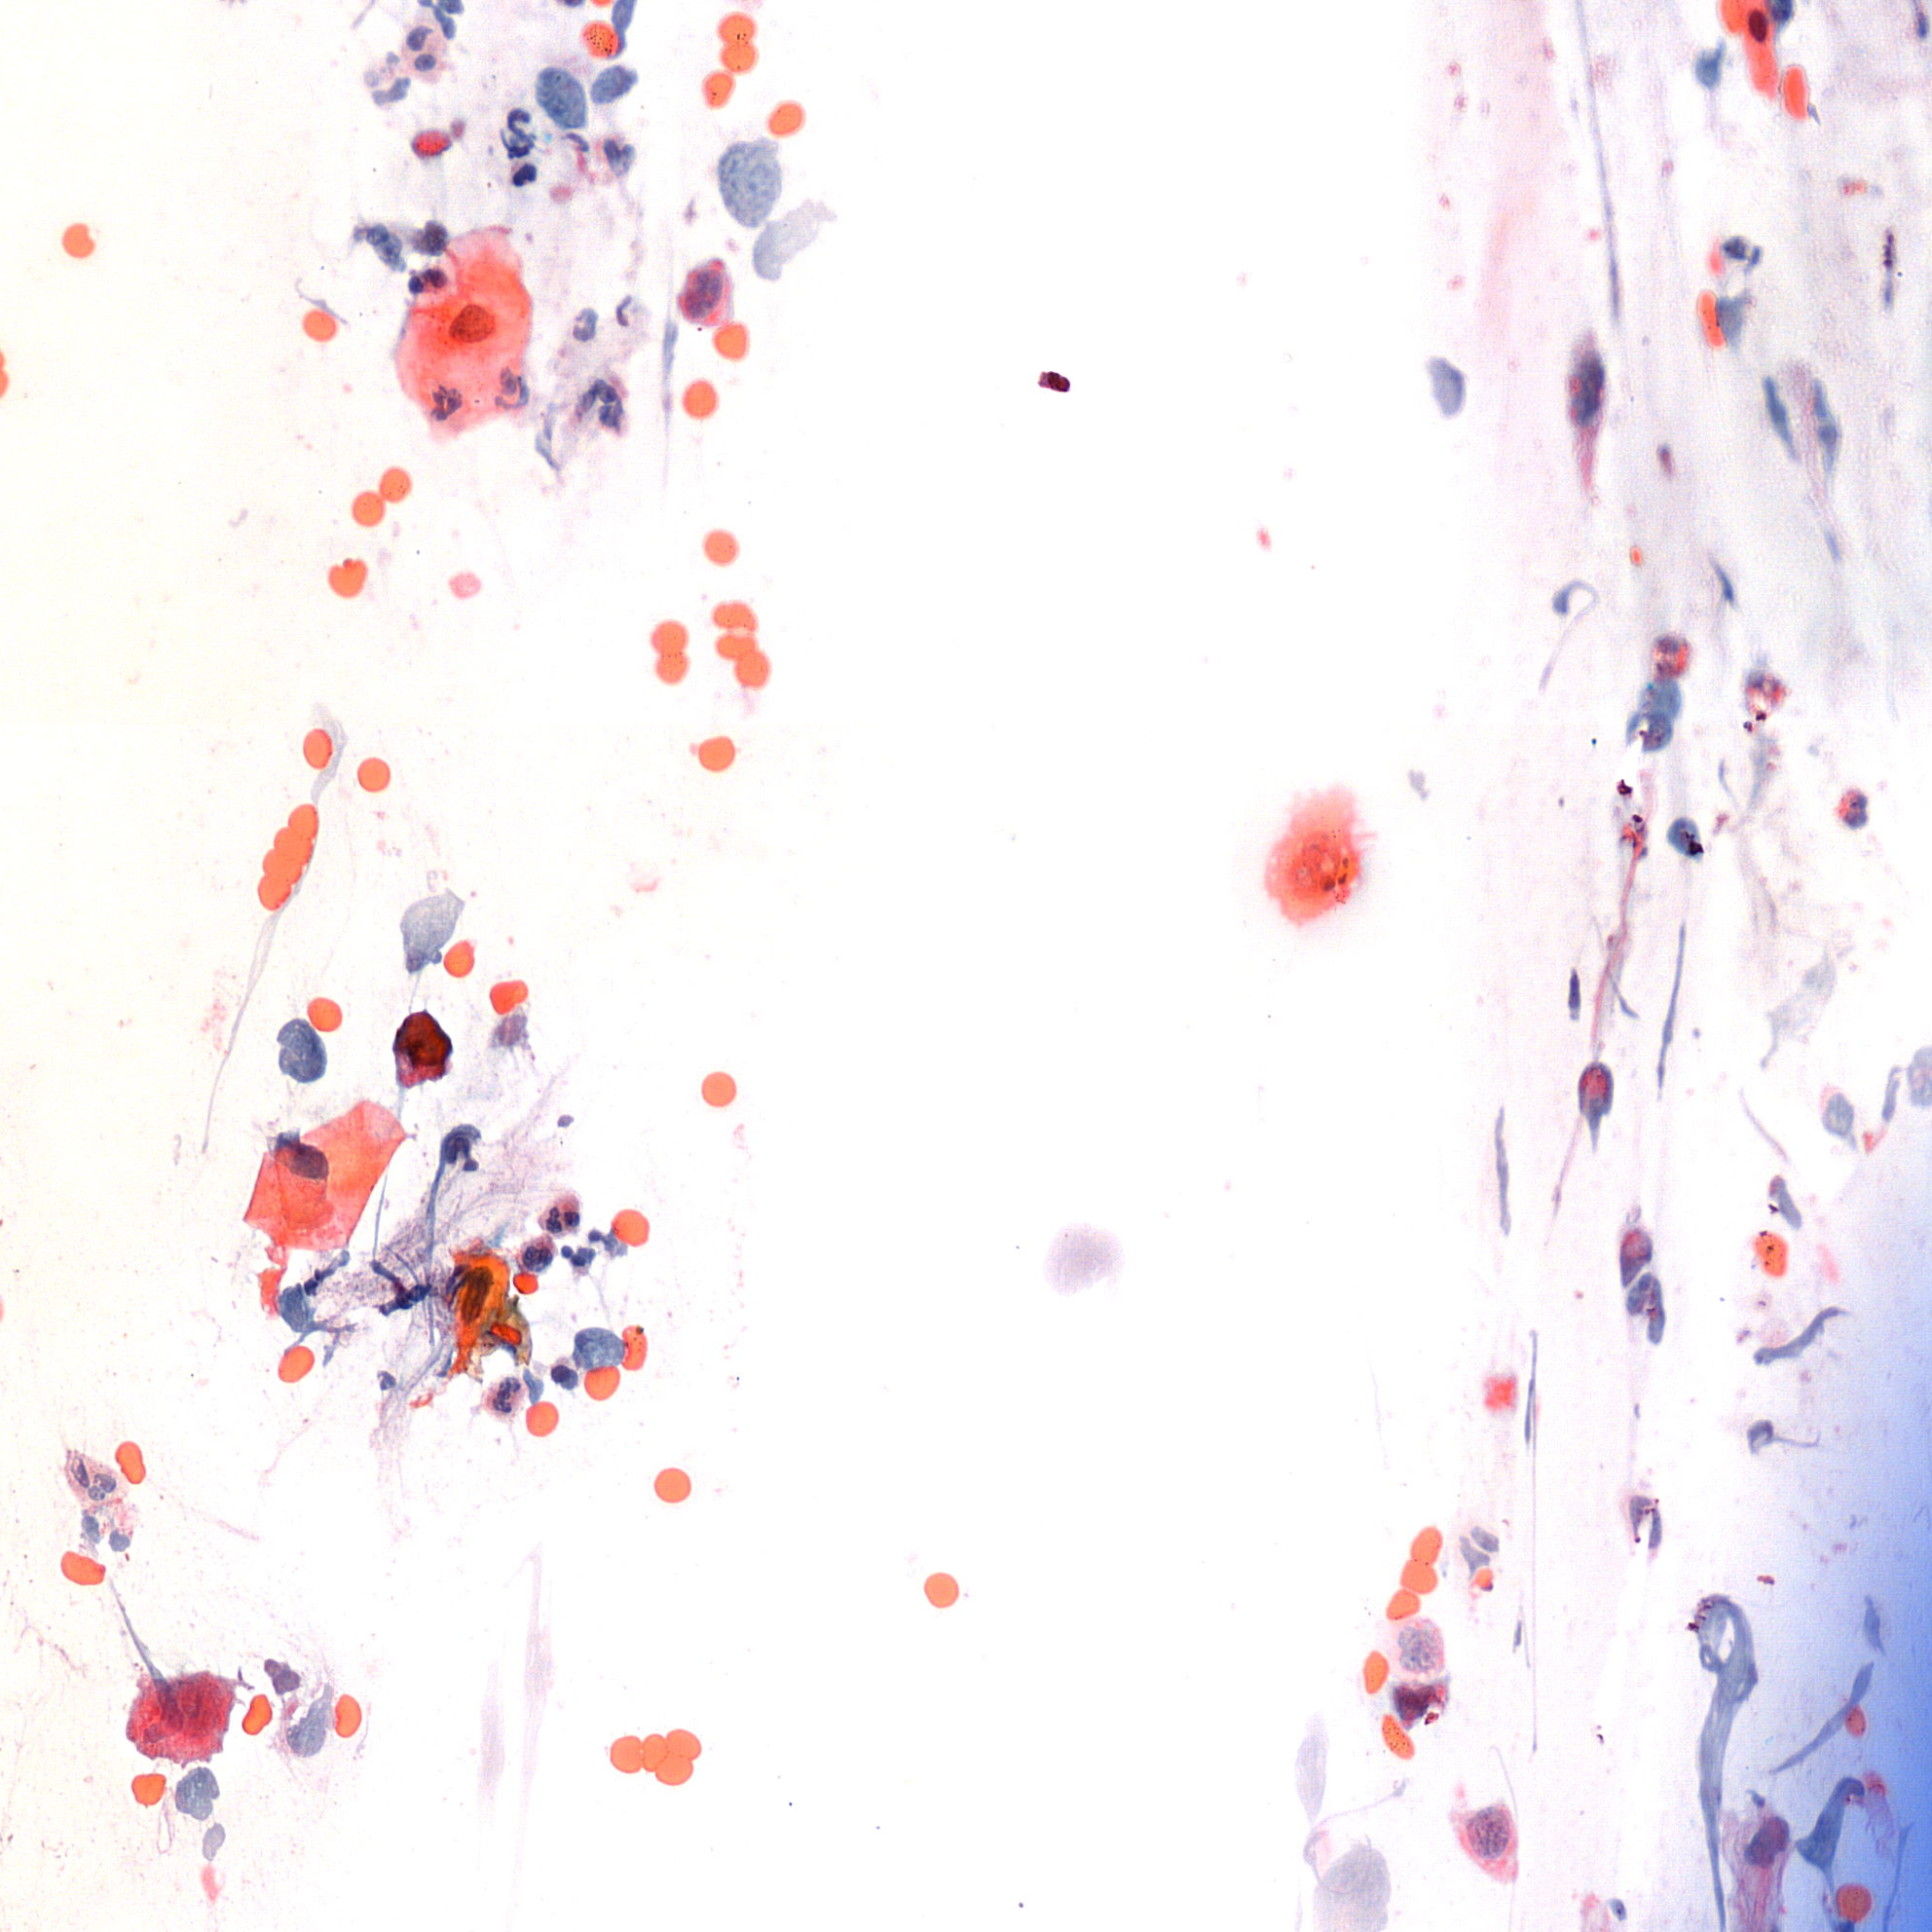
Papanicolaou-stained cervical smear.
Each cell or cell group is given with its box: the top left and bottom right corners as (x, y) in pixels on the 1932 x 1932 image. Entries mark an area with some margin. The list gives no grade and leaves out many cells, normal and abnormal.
Epithelial cell abnormality at (307, 149), (639, 523)
Epithelial cell abnormality at (1168, 699), (1471, 1003)
Epithelial cell abnormality at (152, 1014), (493, 1341)
Epithelial cell abnormality at (334, 1210), (563, 1431)